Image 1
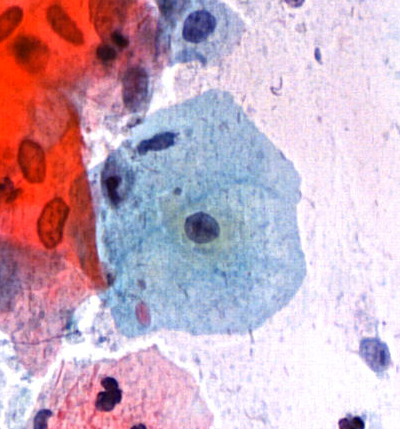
Cervical cytology (conventional smear), Papanicolaou stain.
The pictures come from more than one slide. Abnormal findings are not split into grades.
Read as normal, NILM.
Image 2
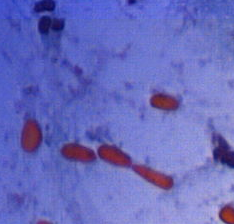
Read as not suitable for evaluation.